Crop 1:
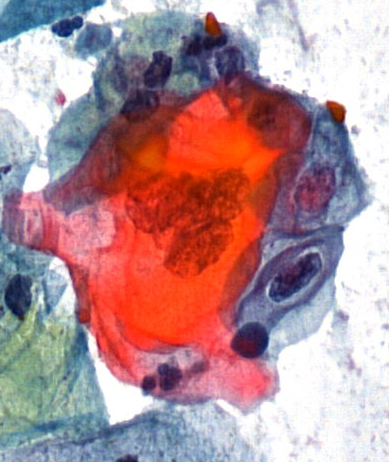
Conventional Pap smear, Papanicolaou stain, scanned with a 20x objective.
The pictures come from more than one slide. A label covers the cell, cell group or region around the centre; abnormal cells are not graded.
Screening result: abnormal cells (epithelial cell abnormality)
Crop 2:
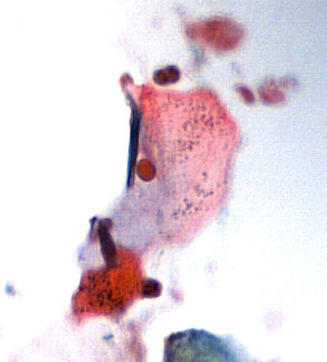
Screening result: unsuitable for assessment
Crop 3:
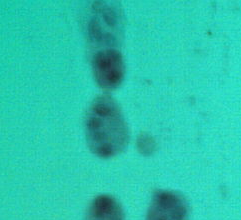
Screening result: unsuitable for assessment